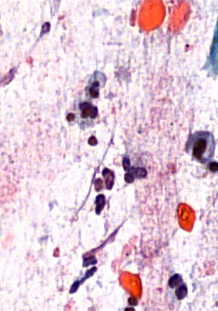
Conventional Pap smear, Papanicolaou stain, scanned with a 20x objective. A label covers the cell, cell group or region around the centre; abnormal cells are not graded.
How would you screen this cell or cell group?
Classified as not suitable for evaluation.